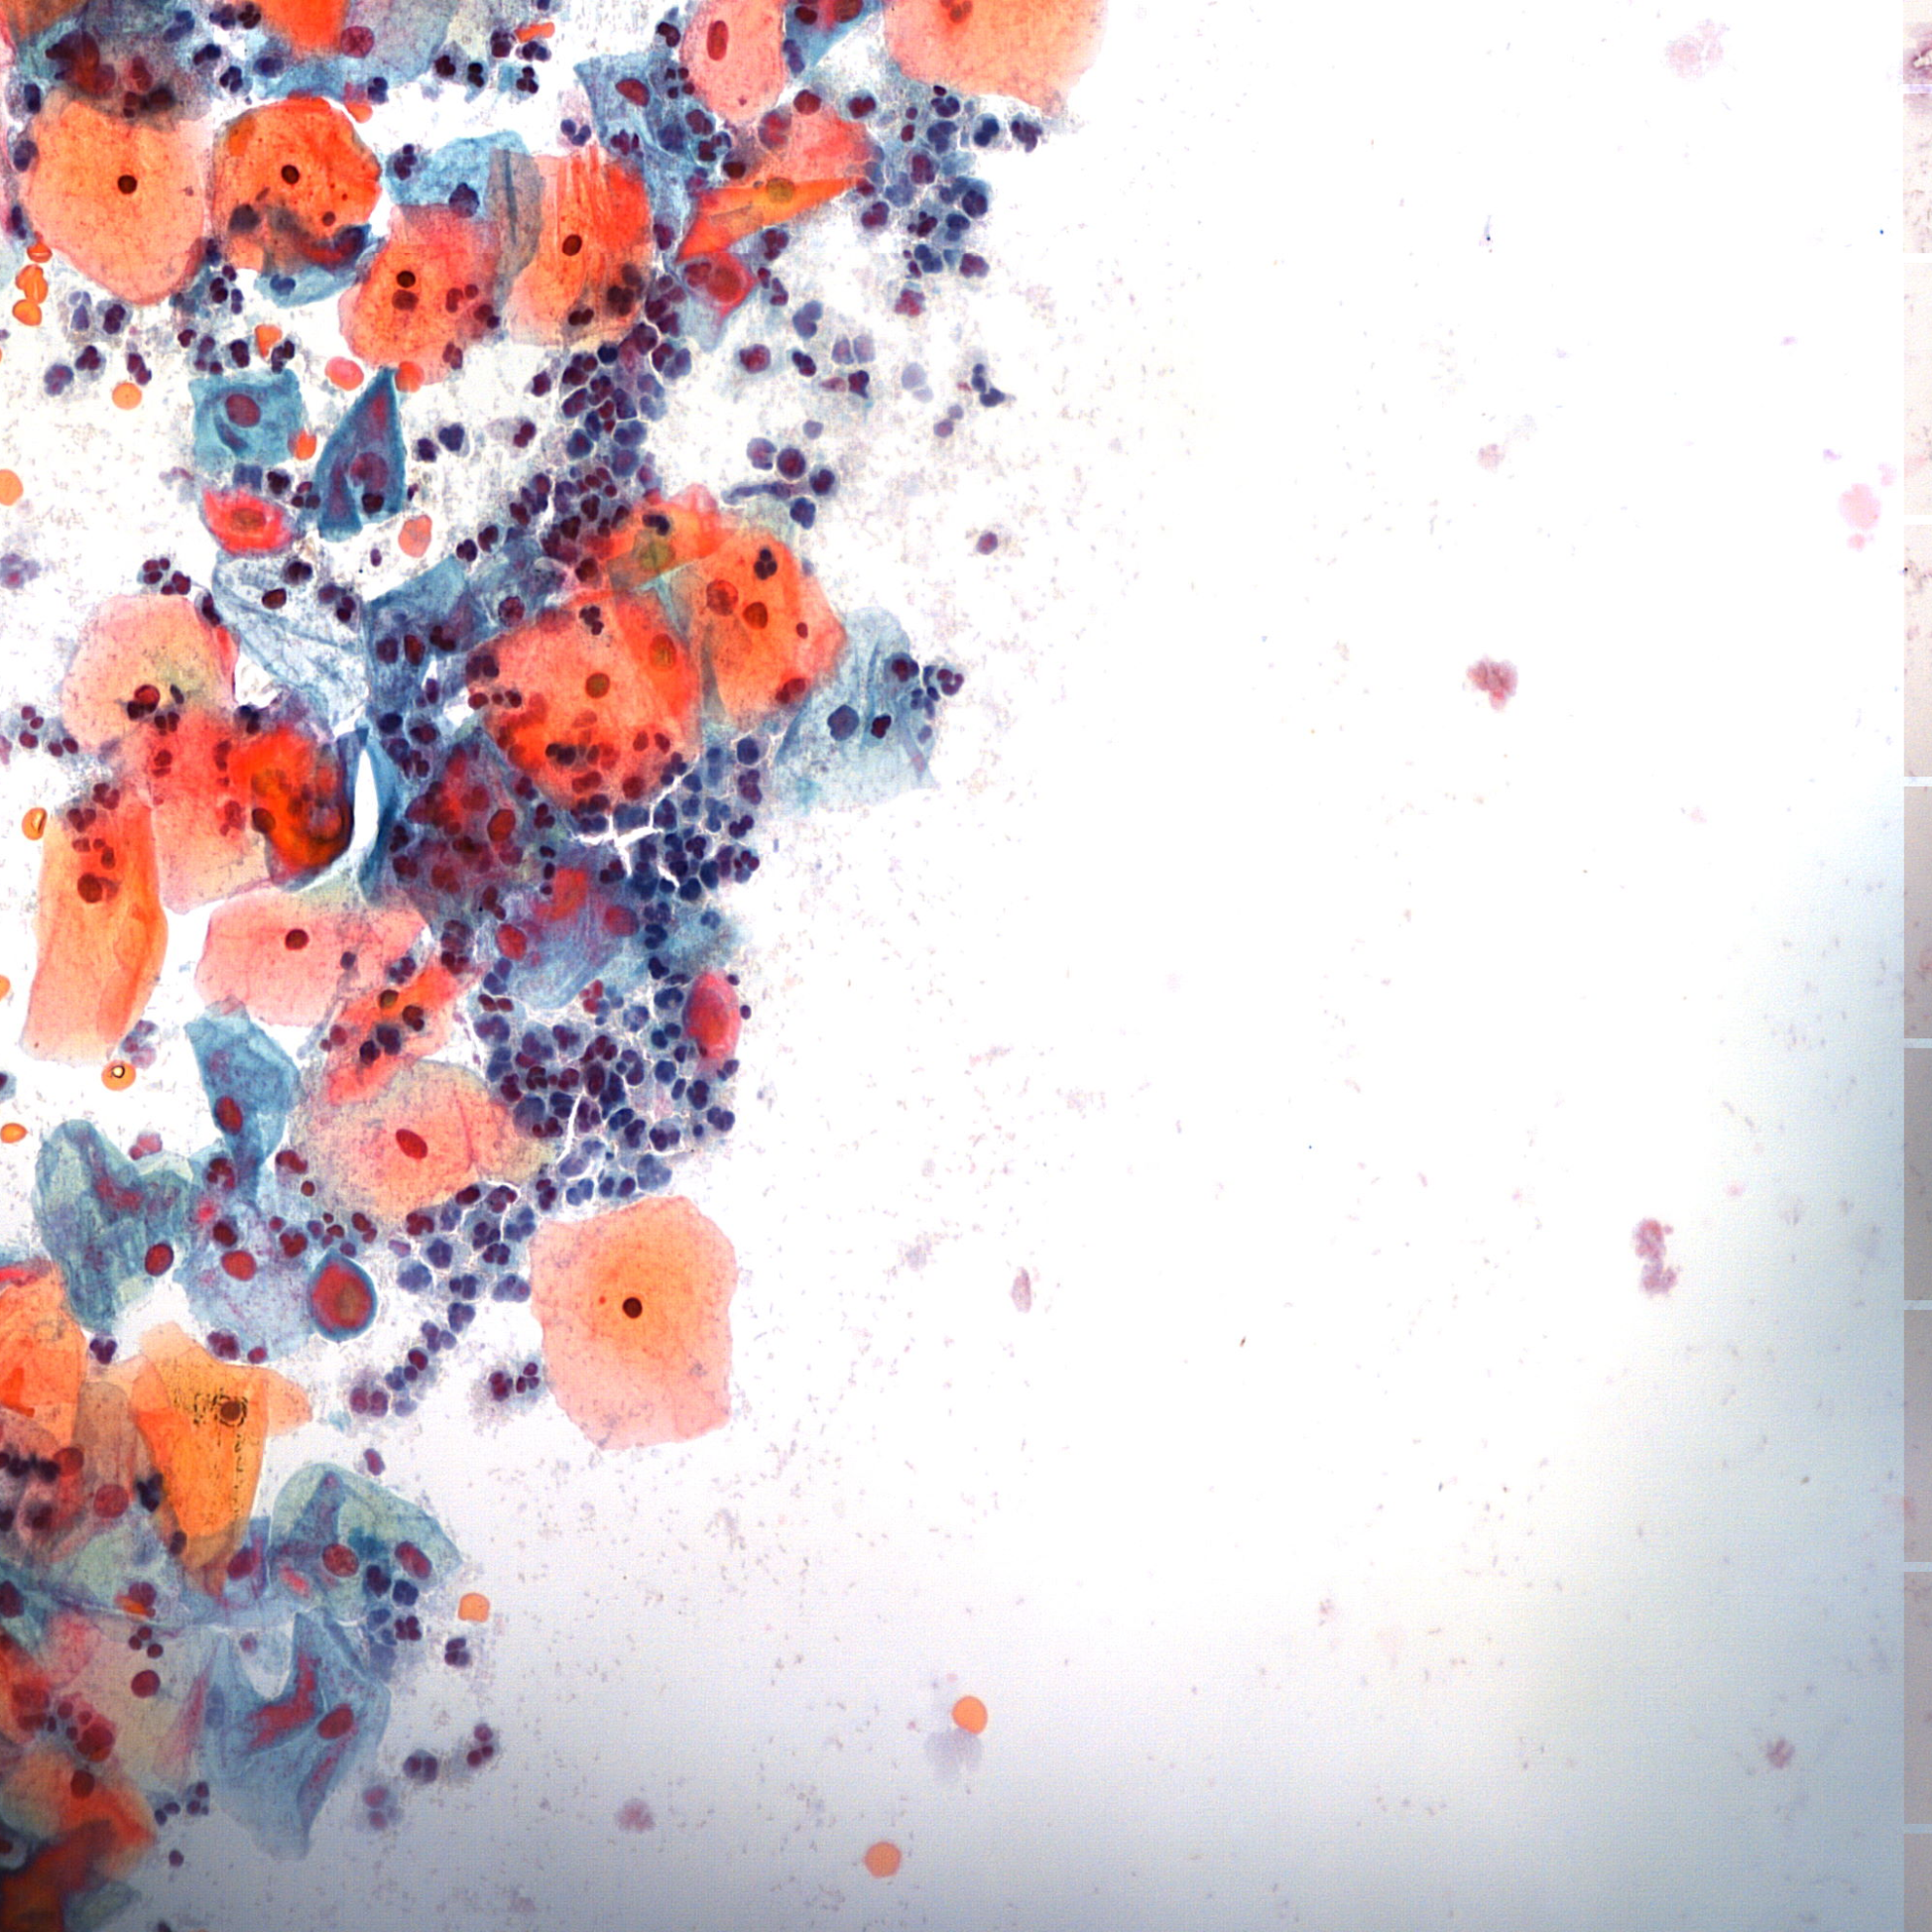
Papanicolaou-stained cervical smear.
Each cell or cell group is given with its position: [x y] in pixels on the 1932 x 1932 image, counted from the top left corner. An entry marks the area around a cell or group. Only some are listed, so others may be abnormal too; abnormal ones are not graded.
- [386 45]: normal cells (NILM)
- [466 206]: normal cells (NILM)
- [348 1543]: normal cells (NILM)